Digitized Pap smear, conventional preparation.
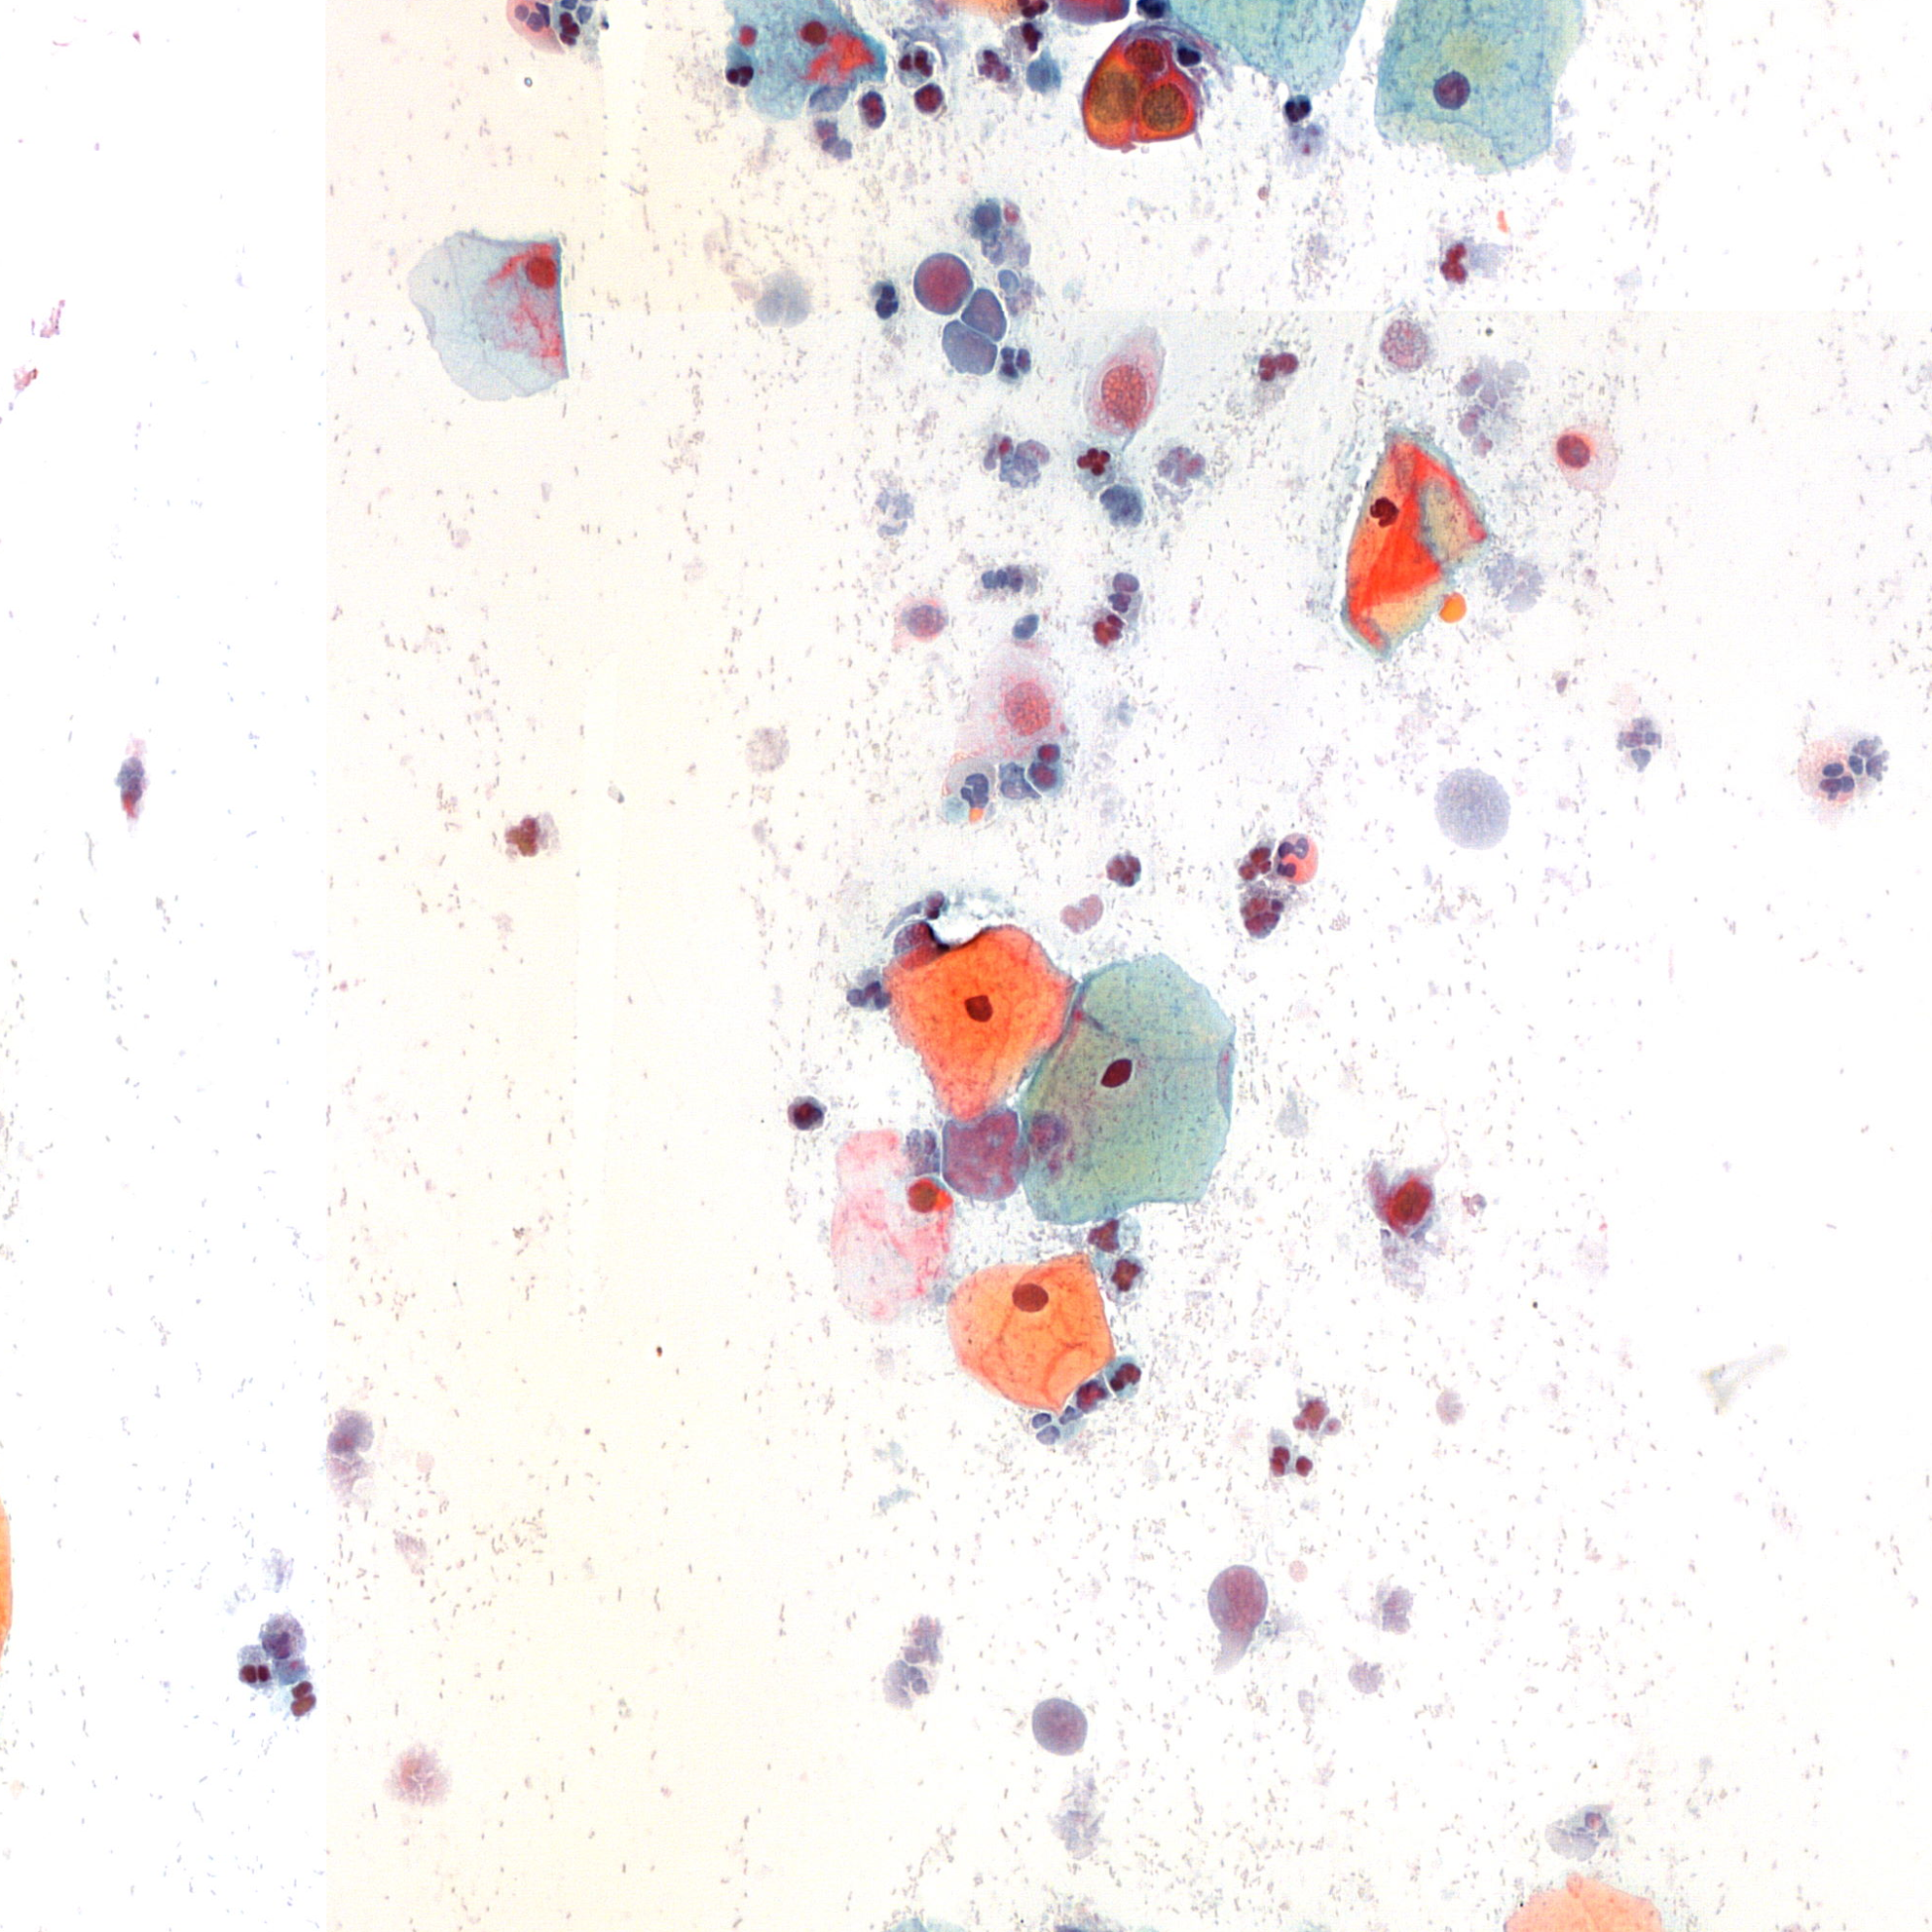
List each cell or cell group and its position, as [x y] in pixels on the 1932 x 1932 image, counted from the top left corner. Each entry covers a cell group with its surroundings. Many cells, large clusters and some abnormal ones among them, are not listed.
- [1252 39]: abnormal cells (epithelial cell abnormality)
- [803 53]: normal cells (NILM)
- [1472 91]: normal cells (NILM)
- [498 314]: normal cells (NILM)
- [1114 1086]: normal cells (NILM)